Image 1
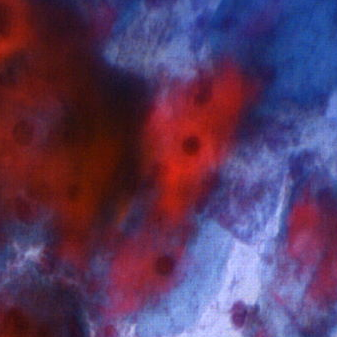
Cervical cytology (conventional smear), Papanicolaou stain.
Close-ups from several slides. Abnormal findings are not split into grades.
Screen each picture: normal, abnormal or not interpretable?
Interpretation: normal cells (NILM).
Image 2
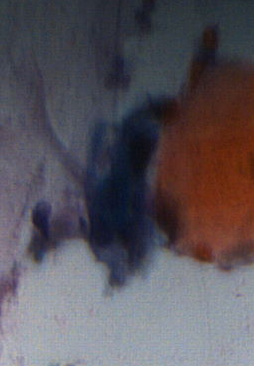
Not suitable for evaluation.
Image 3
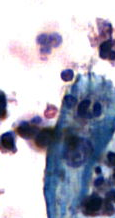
Classified as normal cells (NILM).
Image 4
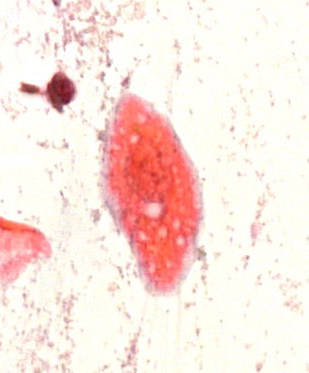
Not suitable for evaluation.
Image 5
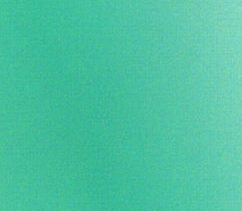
Read as not suitable for evaluation.